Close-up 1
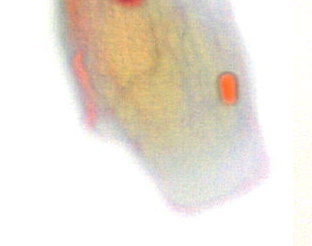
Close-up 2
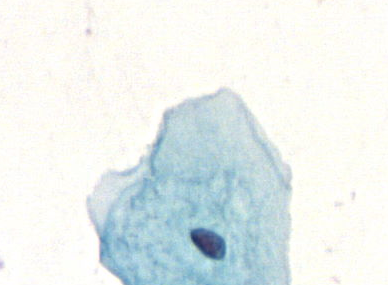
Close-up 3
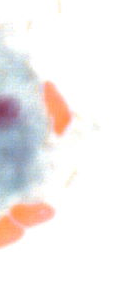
Conventional Pap smear, Papanicolaou stain, scanned with a 20x objective.
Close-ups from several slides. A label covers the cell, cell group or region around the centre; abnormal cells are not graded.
Close-up 1: negative for intraepithelial lesion or malignancy (NILM)
Close-up 2: negative for intraepithelial lesion or malignancy (NILM)
Close-up 3: unsuitable for assessment